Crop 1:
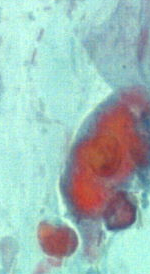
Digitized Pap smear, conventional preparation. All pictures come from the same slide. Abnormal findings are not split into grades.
{"screening_result": "not interpretable"}
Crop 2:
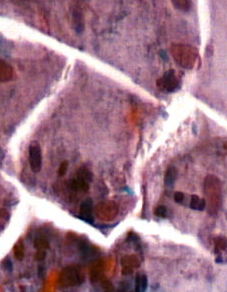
{"screening_result": "not interpretable"}
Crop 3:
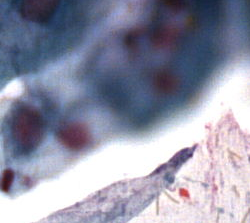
{"screening_result": "not interpretable"}
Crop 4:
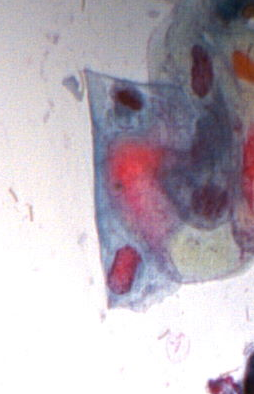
{"screening_result": "not interpretable"}
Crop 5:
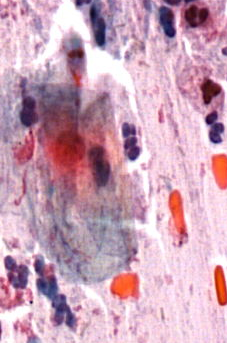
{"screening_result": "not interpretable"}